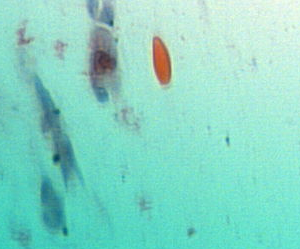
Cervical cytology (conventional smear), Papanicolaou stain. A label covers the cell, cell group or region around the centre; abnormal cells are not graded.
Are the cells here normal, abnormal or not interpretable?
Classified as unsuitable for assessment.